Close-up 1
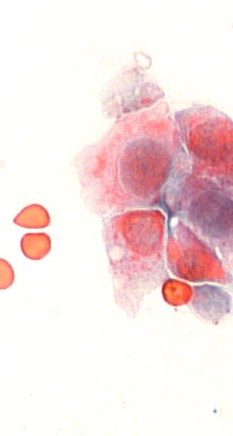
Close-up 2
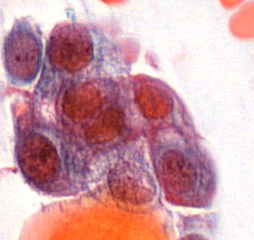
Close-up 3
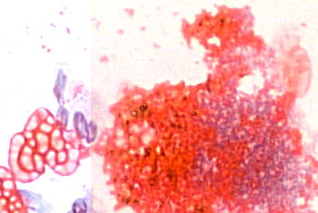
Papanicolaou-stained cervical smear.
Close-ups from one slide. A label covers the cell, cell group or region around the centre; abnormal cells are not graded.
Close-up 1: epithelial cell abnormality
Close-up 2: epithelial cell abnormality
Close-up 3: not interpretable